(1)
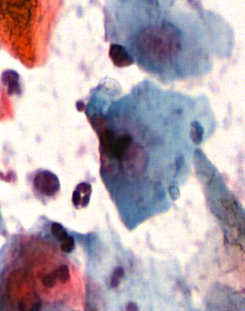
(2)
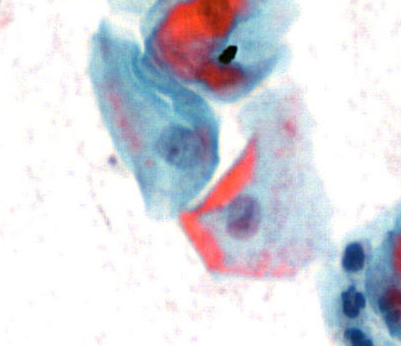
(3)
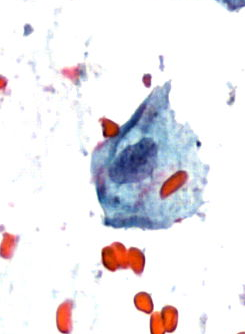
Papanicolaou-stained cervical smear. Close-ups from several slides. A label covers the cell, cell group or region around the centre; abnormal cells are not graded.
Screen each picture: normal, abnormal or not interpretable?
Image 1: no epithelial abnormality (NILM)
Image 2: no epithelial abnormality (NILM)
Image 3: epithelial cell abnormality